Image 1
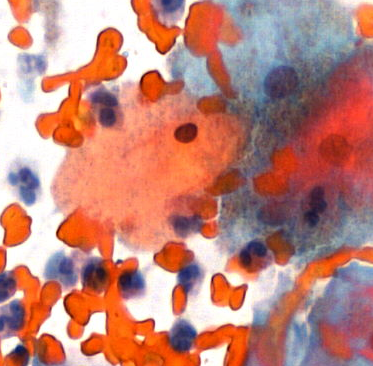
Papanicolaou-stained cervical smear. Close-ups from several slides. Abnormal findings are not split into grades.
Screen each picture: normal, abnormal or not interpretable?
Interpretation: no epithelial abnormality (NILM).
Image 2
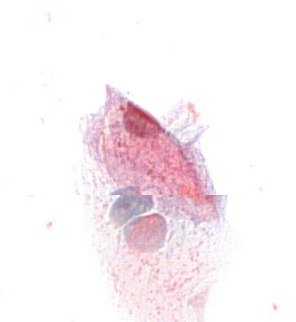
Epithelial cell abnormality.
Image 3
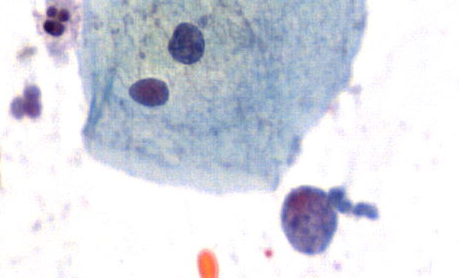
Read as no epithelial abnormality (NILM).
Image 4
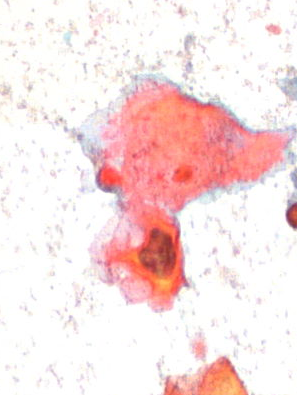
Read as unsuitable for assessment.
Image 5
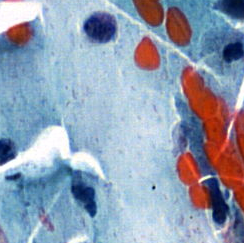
Unsuitable for assessment.
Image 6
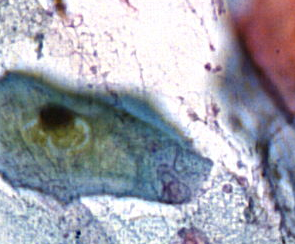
Unsuitable for assessment.